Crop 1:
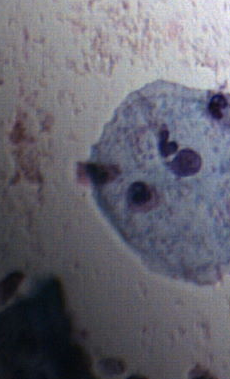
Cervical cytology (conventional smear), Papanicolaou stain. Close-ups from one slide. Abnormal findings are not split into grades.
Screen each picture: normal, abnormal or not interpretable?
Interpretation: no epithelial abnormality (NILM).
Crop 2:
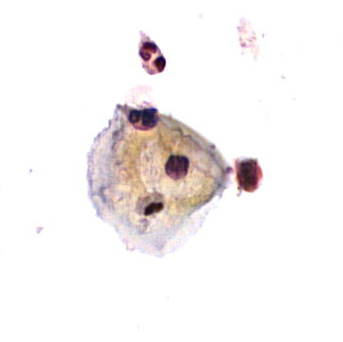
Read as no epithelial abnormality (NILM).
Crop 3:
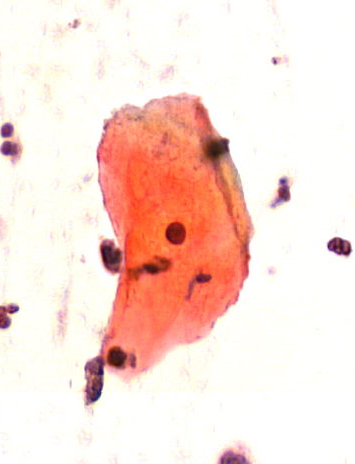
Interpretation: no epithelial abnormality (NILM).
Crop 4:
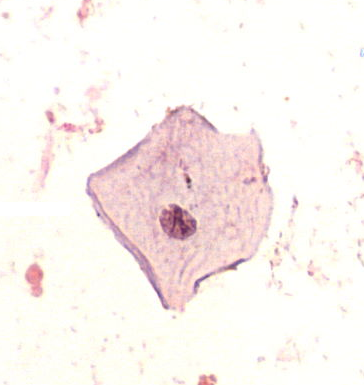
No epithelial abnormality (NILM).